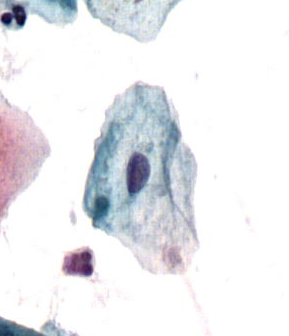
Papanicolaou-stained cervical smear.
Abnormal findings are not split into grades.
Screening result: negative for intraepithelial lesion or malignancy (NILM)